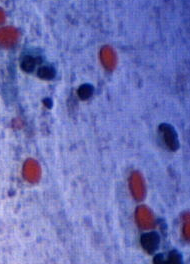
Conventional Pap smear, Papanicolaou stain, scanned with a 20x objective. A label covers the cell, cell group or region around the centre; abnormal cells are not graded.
Not interpretable.